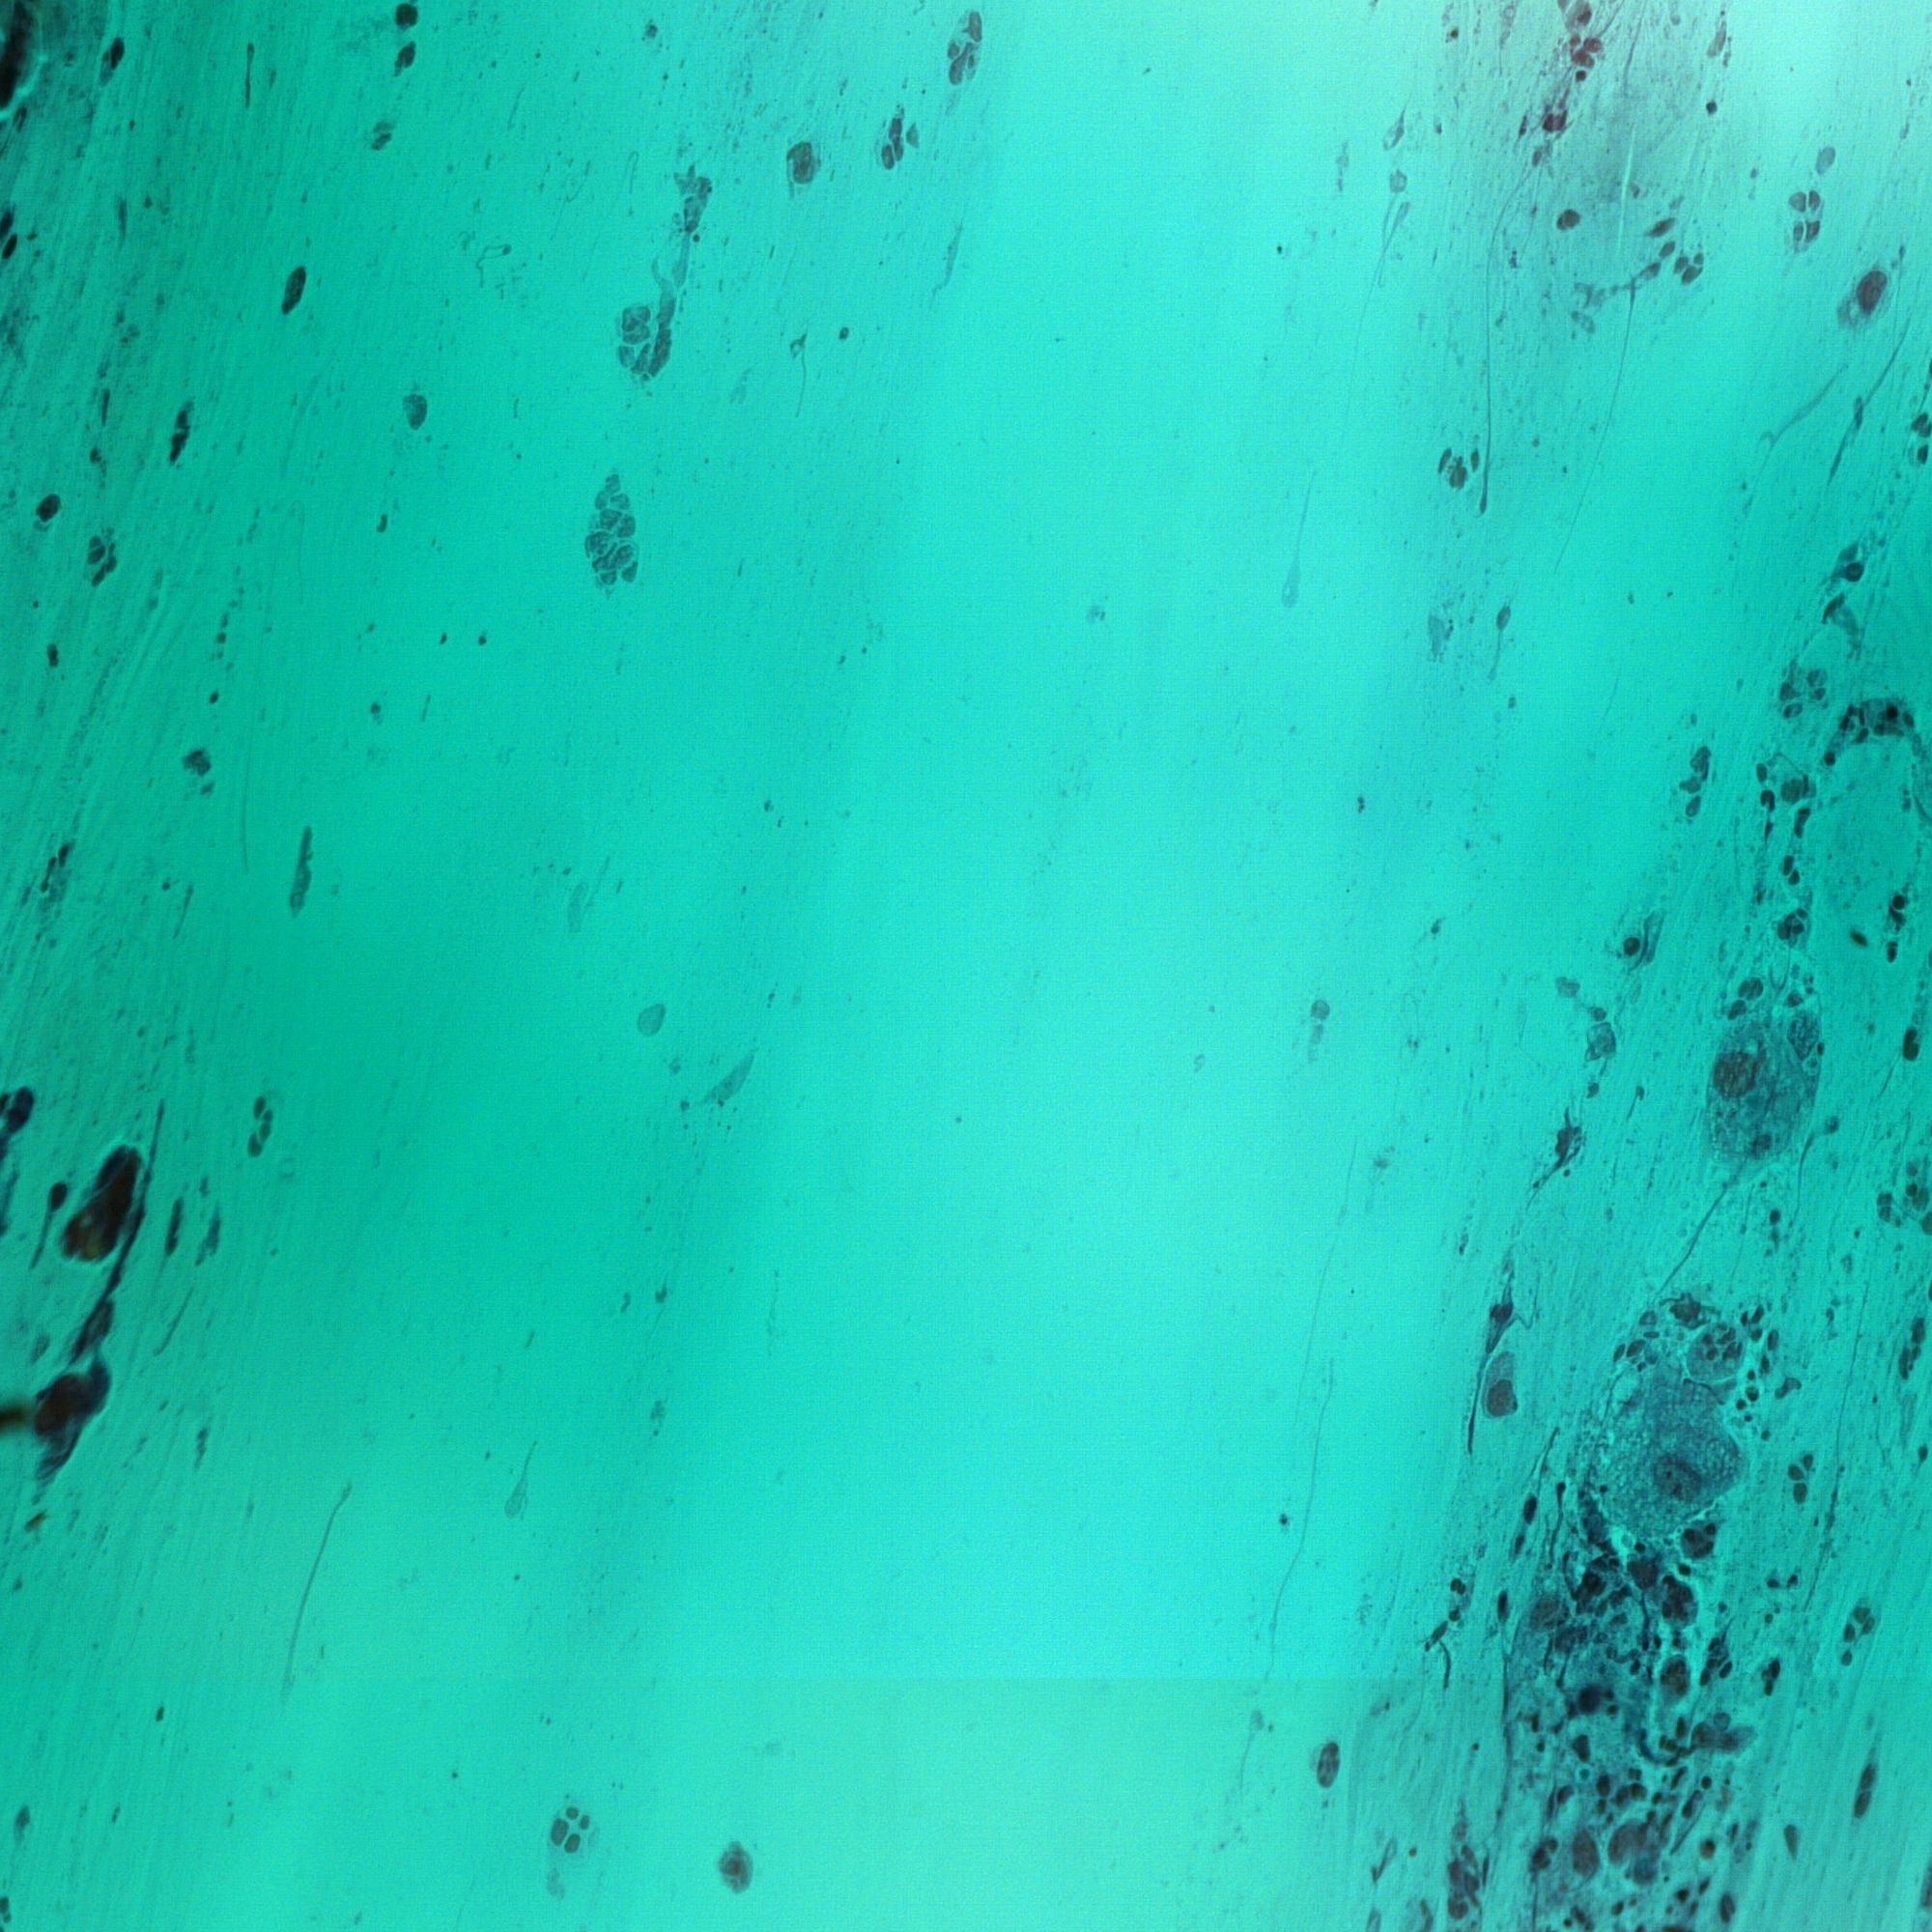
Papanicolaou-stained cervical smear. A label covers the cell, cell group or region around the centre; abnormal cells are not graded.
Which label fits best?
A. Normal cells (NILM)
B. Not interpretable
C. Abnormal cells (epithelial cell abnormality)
B. Not interpretable